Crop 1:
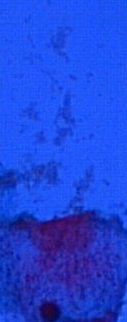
Papanicolaou-stained cervical smear.
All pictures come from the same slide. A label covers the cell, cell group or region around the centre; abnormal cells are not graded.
{"screening_result": "not interpretable"}
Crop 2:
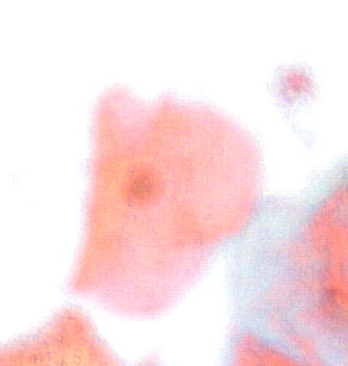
{"screening_result": "not interpretable"}
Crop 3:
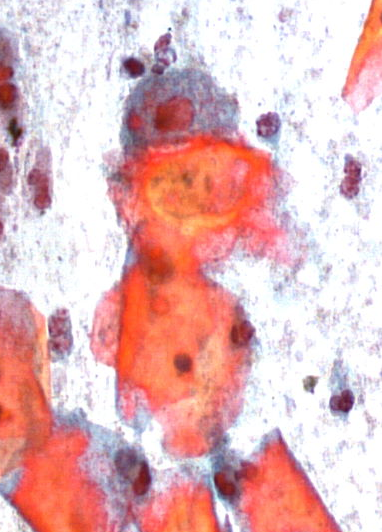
{"screening_result": "normal cells (NILM)"}